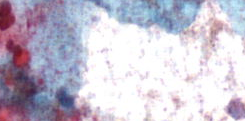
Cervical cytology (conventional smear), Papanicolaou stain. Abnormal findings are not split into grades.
{"screening_result": "not interpretable"}